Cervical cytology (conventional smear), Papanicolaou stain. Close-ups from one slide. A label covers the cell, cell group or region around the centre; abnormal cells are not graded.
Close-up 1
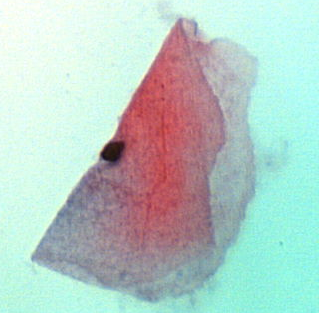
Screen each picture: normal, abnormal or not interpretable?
Read as normal, NILM.
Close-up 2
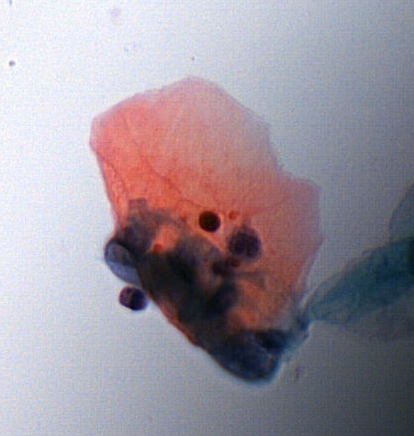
Normal, NILM.
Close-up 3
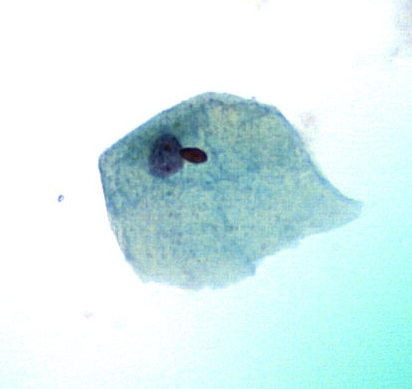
Classified as normal, NILM.
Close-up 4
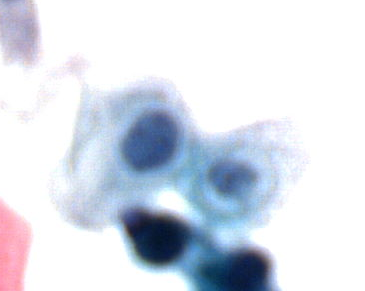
Seen here: abnormal cells (epithelial cell abnormality).